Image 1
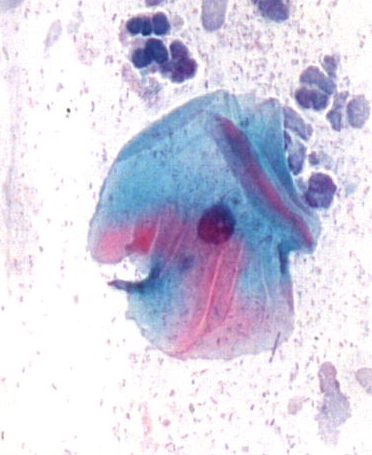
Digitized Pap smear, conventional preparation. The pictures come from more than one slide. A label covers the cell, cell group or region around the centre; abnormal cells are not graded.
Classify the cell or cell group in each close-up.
Seen here: normal, NILM.
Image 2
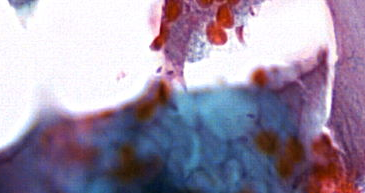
Interpretation: not interpretable.
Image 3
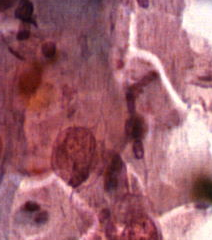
Interpretation: abnormal cells (epithelial cell abnormality).
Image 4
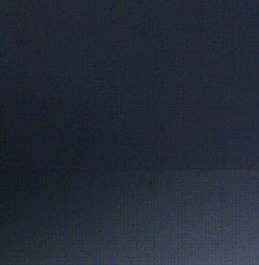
Classified as not interpretable.
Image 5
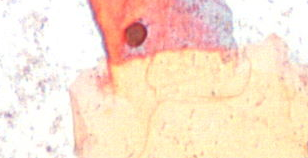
Read as not interpretable.
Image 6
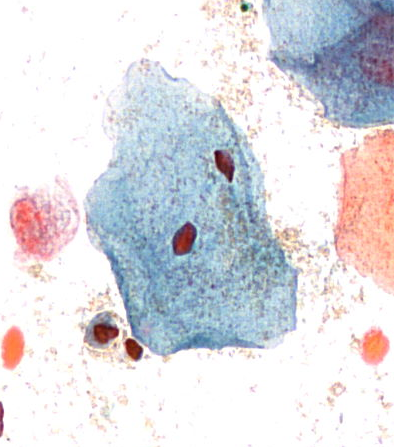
Interpretation: normal, NILM.